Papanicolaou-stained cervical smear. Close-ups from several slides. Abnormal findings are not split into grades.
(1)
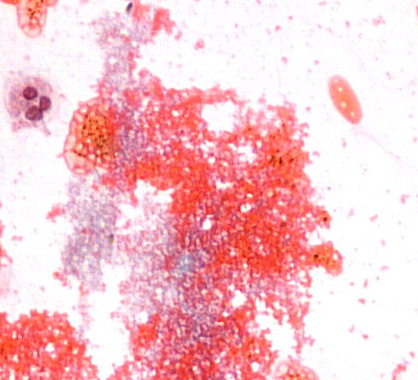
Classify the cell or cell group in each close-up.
Not interpretable.
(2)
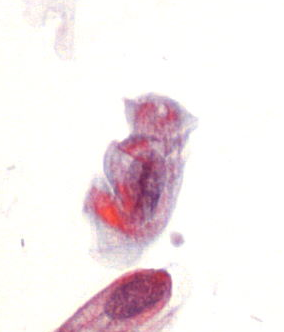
Seen here: not interpretable.
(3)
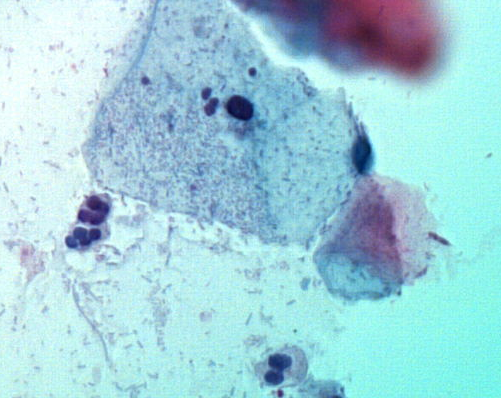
Read as negative for intraepithelial lesion or malignancy (NILM).
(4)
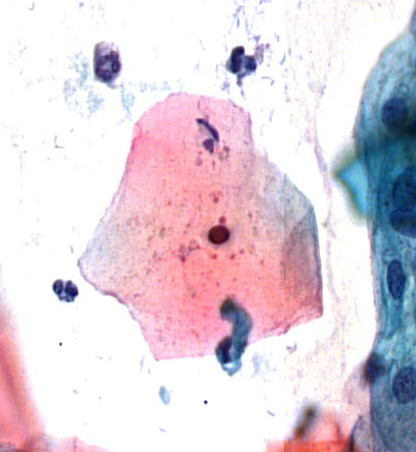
Read as negative for intraepithelial lesion or malignancy (NILM).
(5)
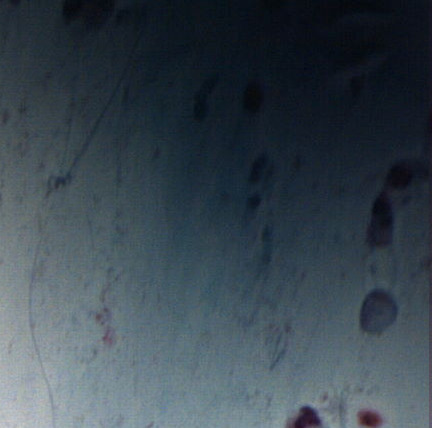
Read as not interpretable.
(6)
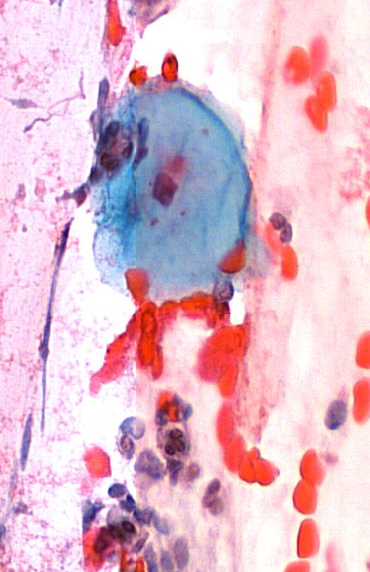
Interpretation: negative for intraepithelial lesion or malignancy (NILM).
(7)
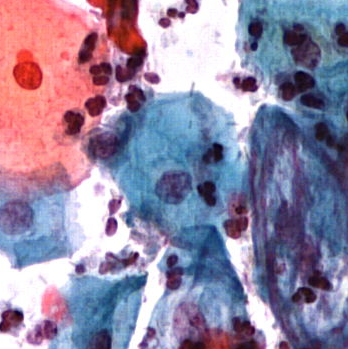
Classified as negative for intraepithelial lesion or malignancy (NILM).
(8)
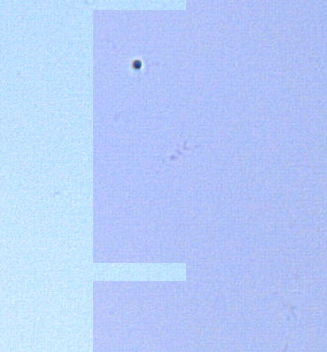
Not interpretable.